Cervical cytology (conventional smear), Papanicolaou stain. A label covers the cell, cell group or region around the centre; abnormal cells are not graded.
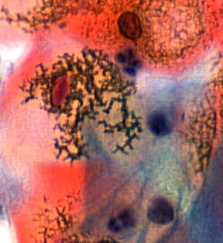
Seen here: not interpretable.